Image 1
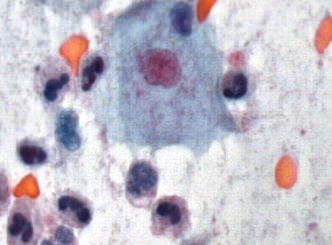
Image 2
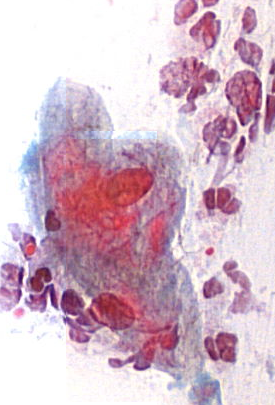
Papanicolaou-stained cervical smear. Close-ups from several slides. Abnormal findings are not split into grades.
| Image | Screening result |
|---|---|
| 1 | normal cells (NILM) |
| 2 | normal cells (NILM) |